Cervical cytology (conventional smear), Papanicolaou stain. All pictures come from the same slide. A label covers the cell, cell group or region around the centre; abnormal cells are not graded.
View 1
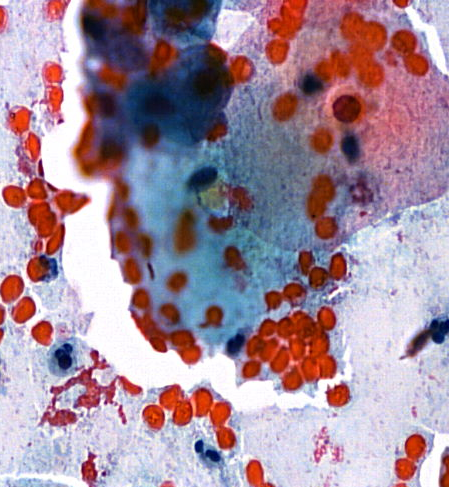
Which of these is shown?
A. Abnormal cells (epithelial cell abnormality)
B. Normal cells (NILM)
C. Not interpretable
B. Normal cells (NILM)
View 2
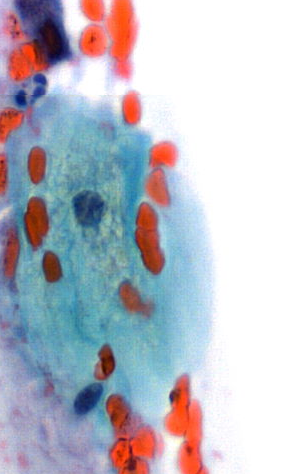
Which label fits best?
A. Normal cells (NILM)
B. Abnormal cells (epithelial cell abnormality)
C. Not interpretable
A. Normal cells (NILM)